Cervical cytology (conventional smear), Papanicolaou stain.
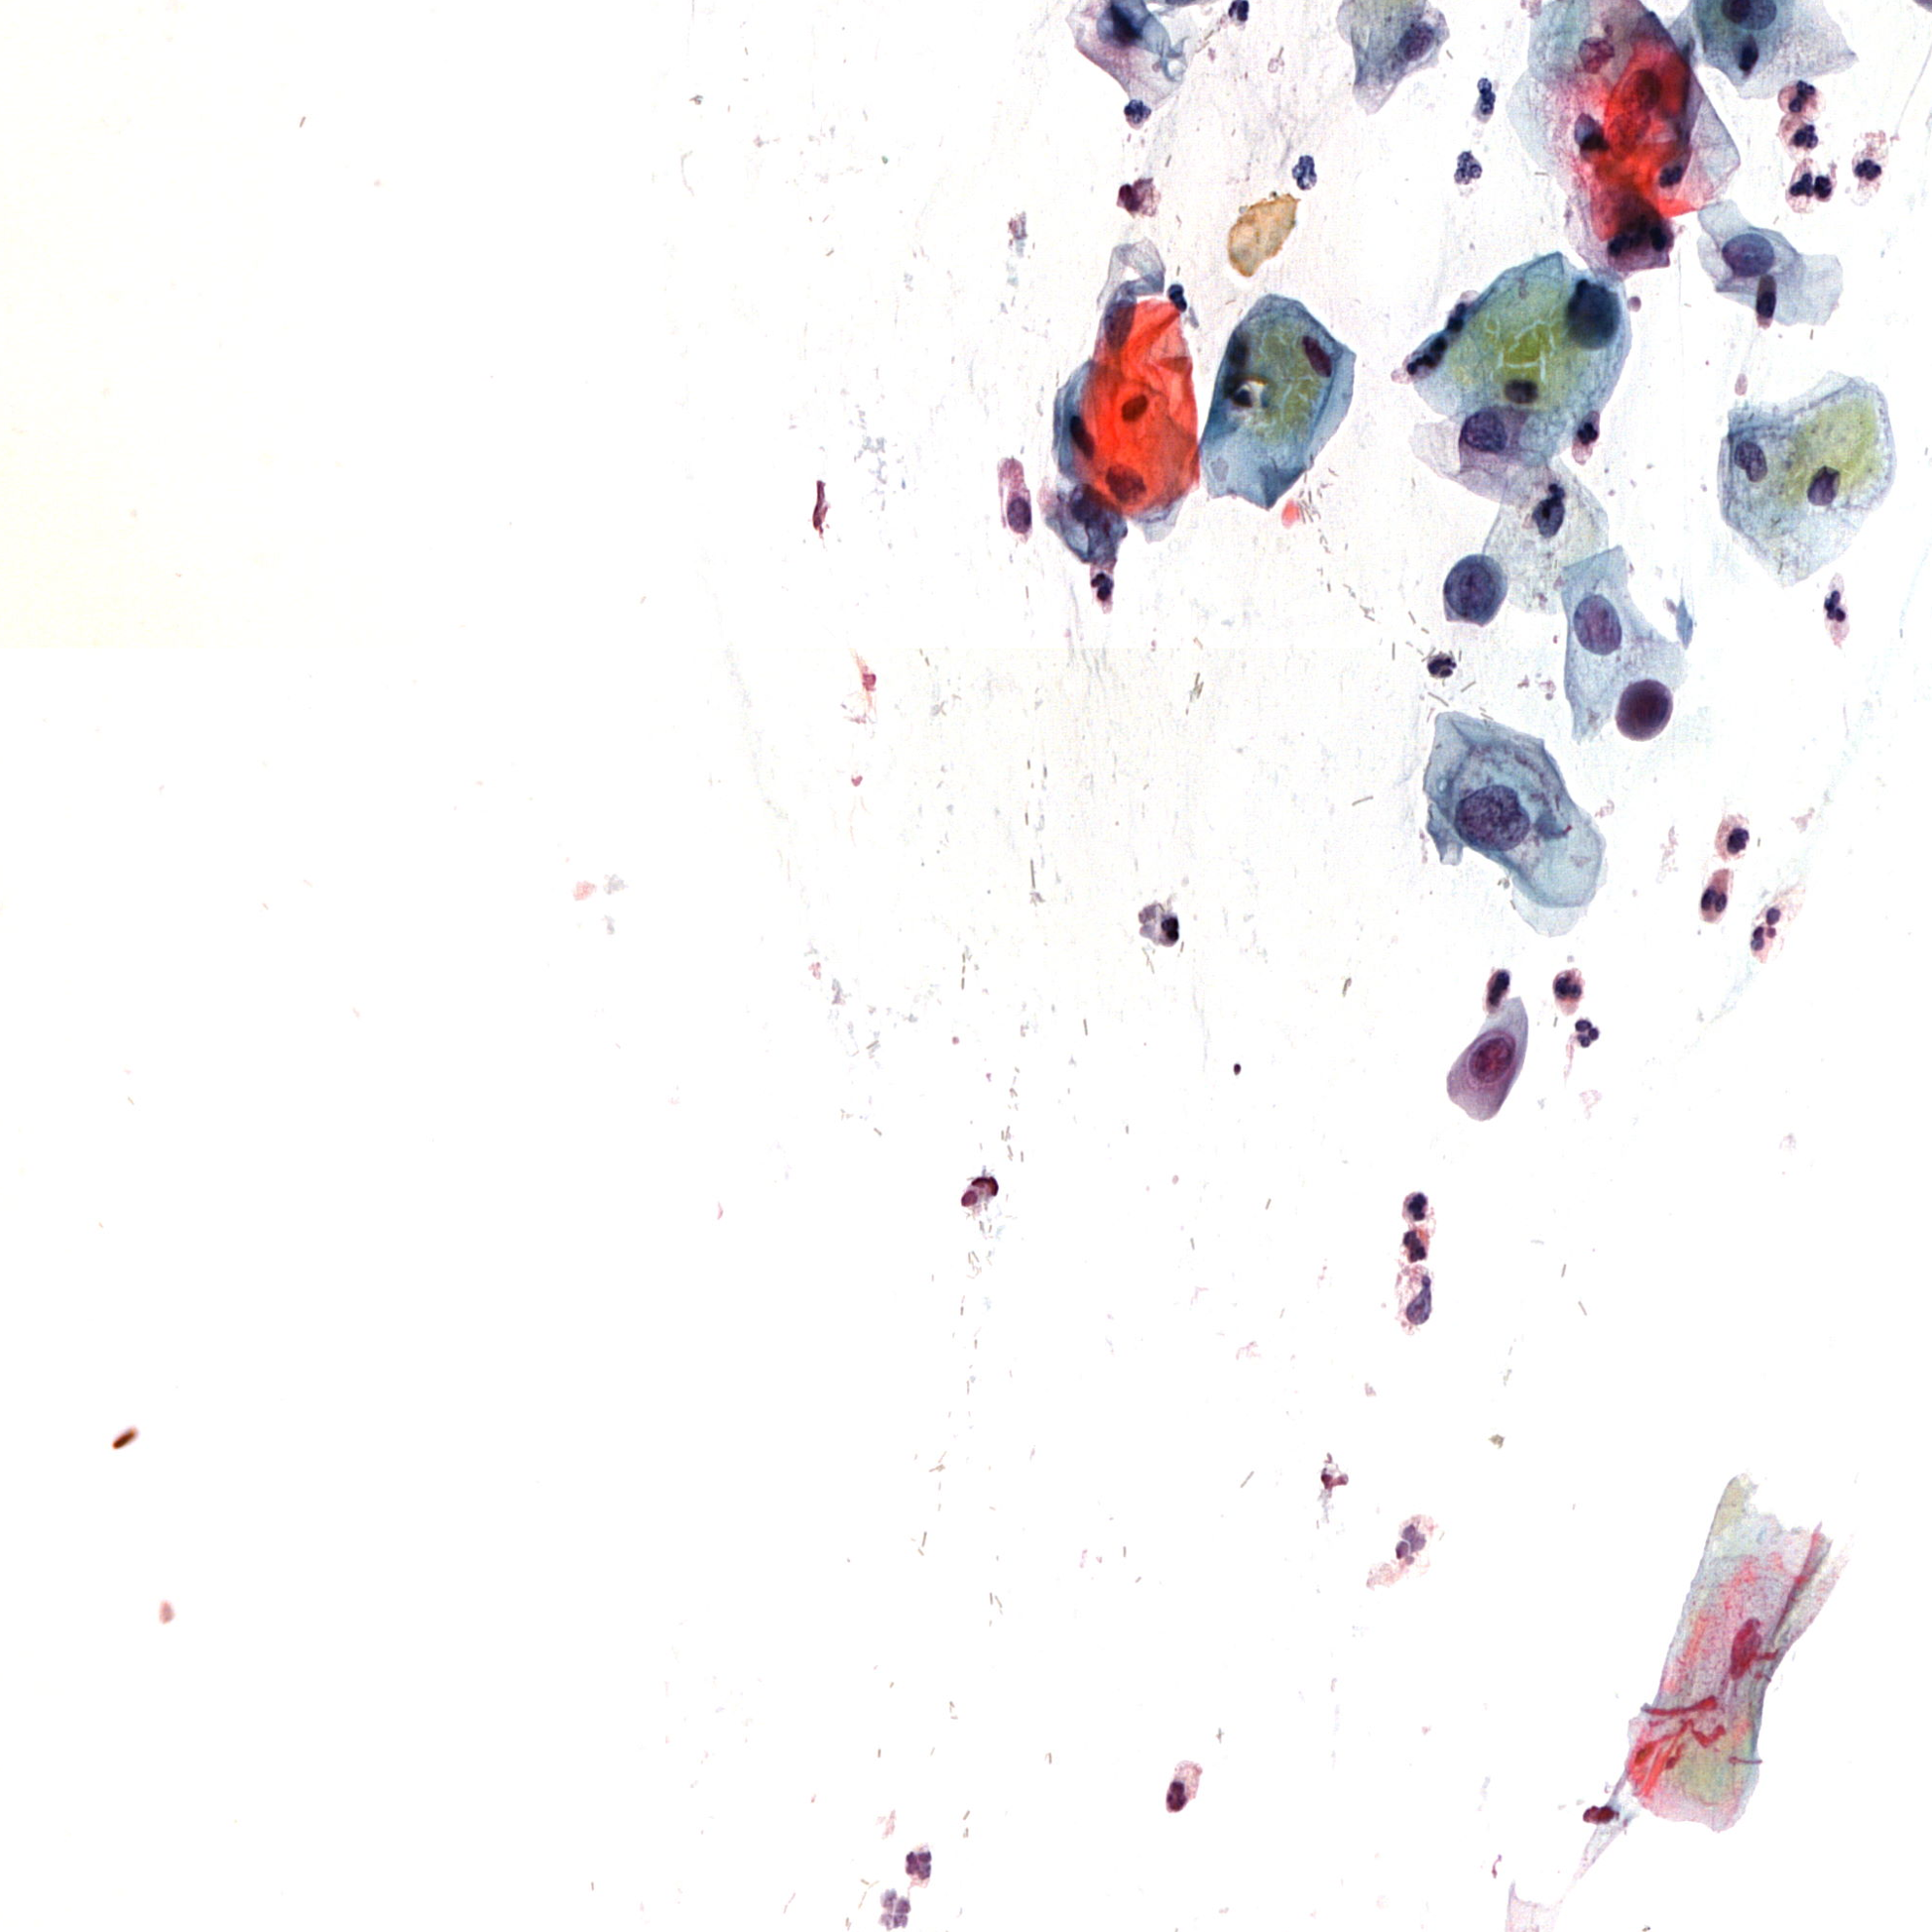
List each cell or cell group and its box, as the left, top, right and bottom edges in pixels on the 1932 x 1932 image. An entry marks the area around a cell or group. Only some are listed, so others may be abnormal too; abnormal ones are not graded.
Abnormal epithelial cells: left=1338, top=629, right=1696, bottom=999
Not suitable for evaluation: left=1599, top=0, right=1891, bottom=151